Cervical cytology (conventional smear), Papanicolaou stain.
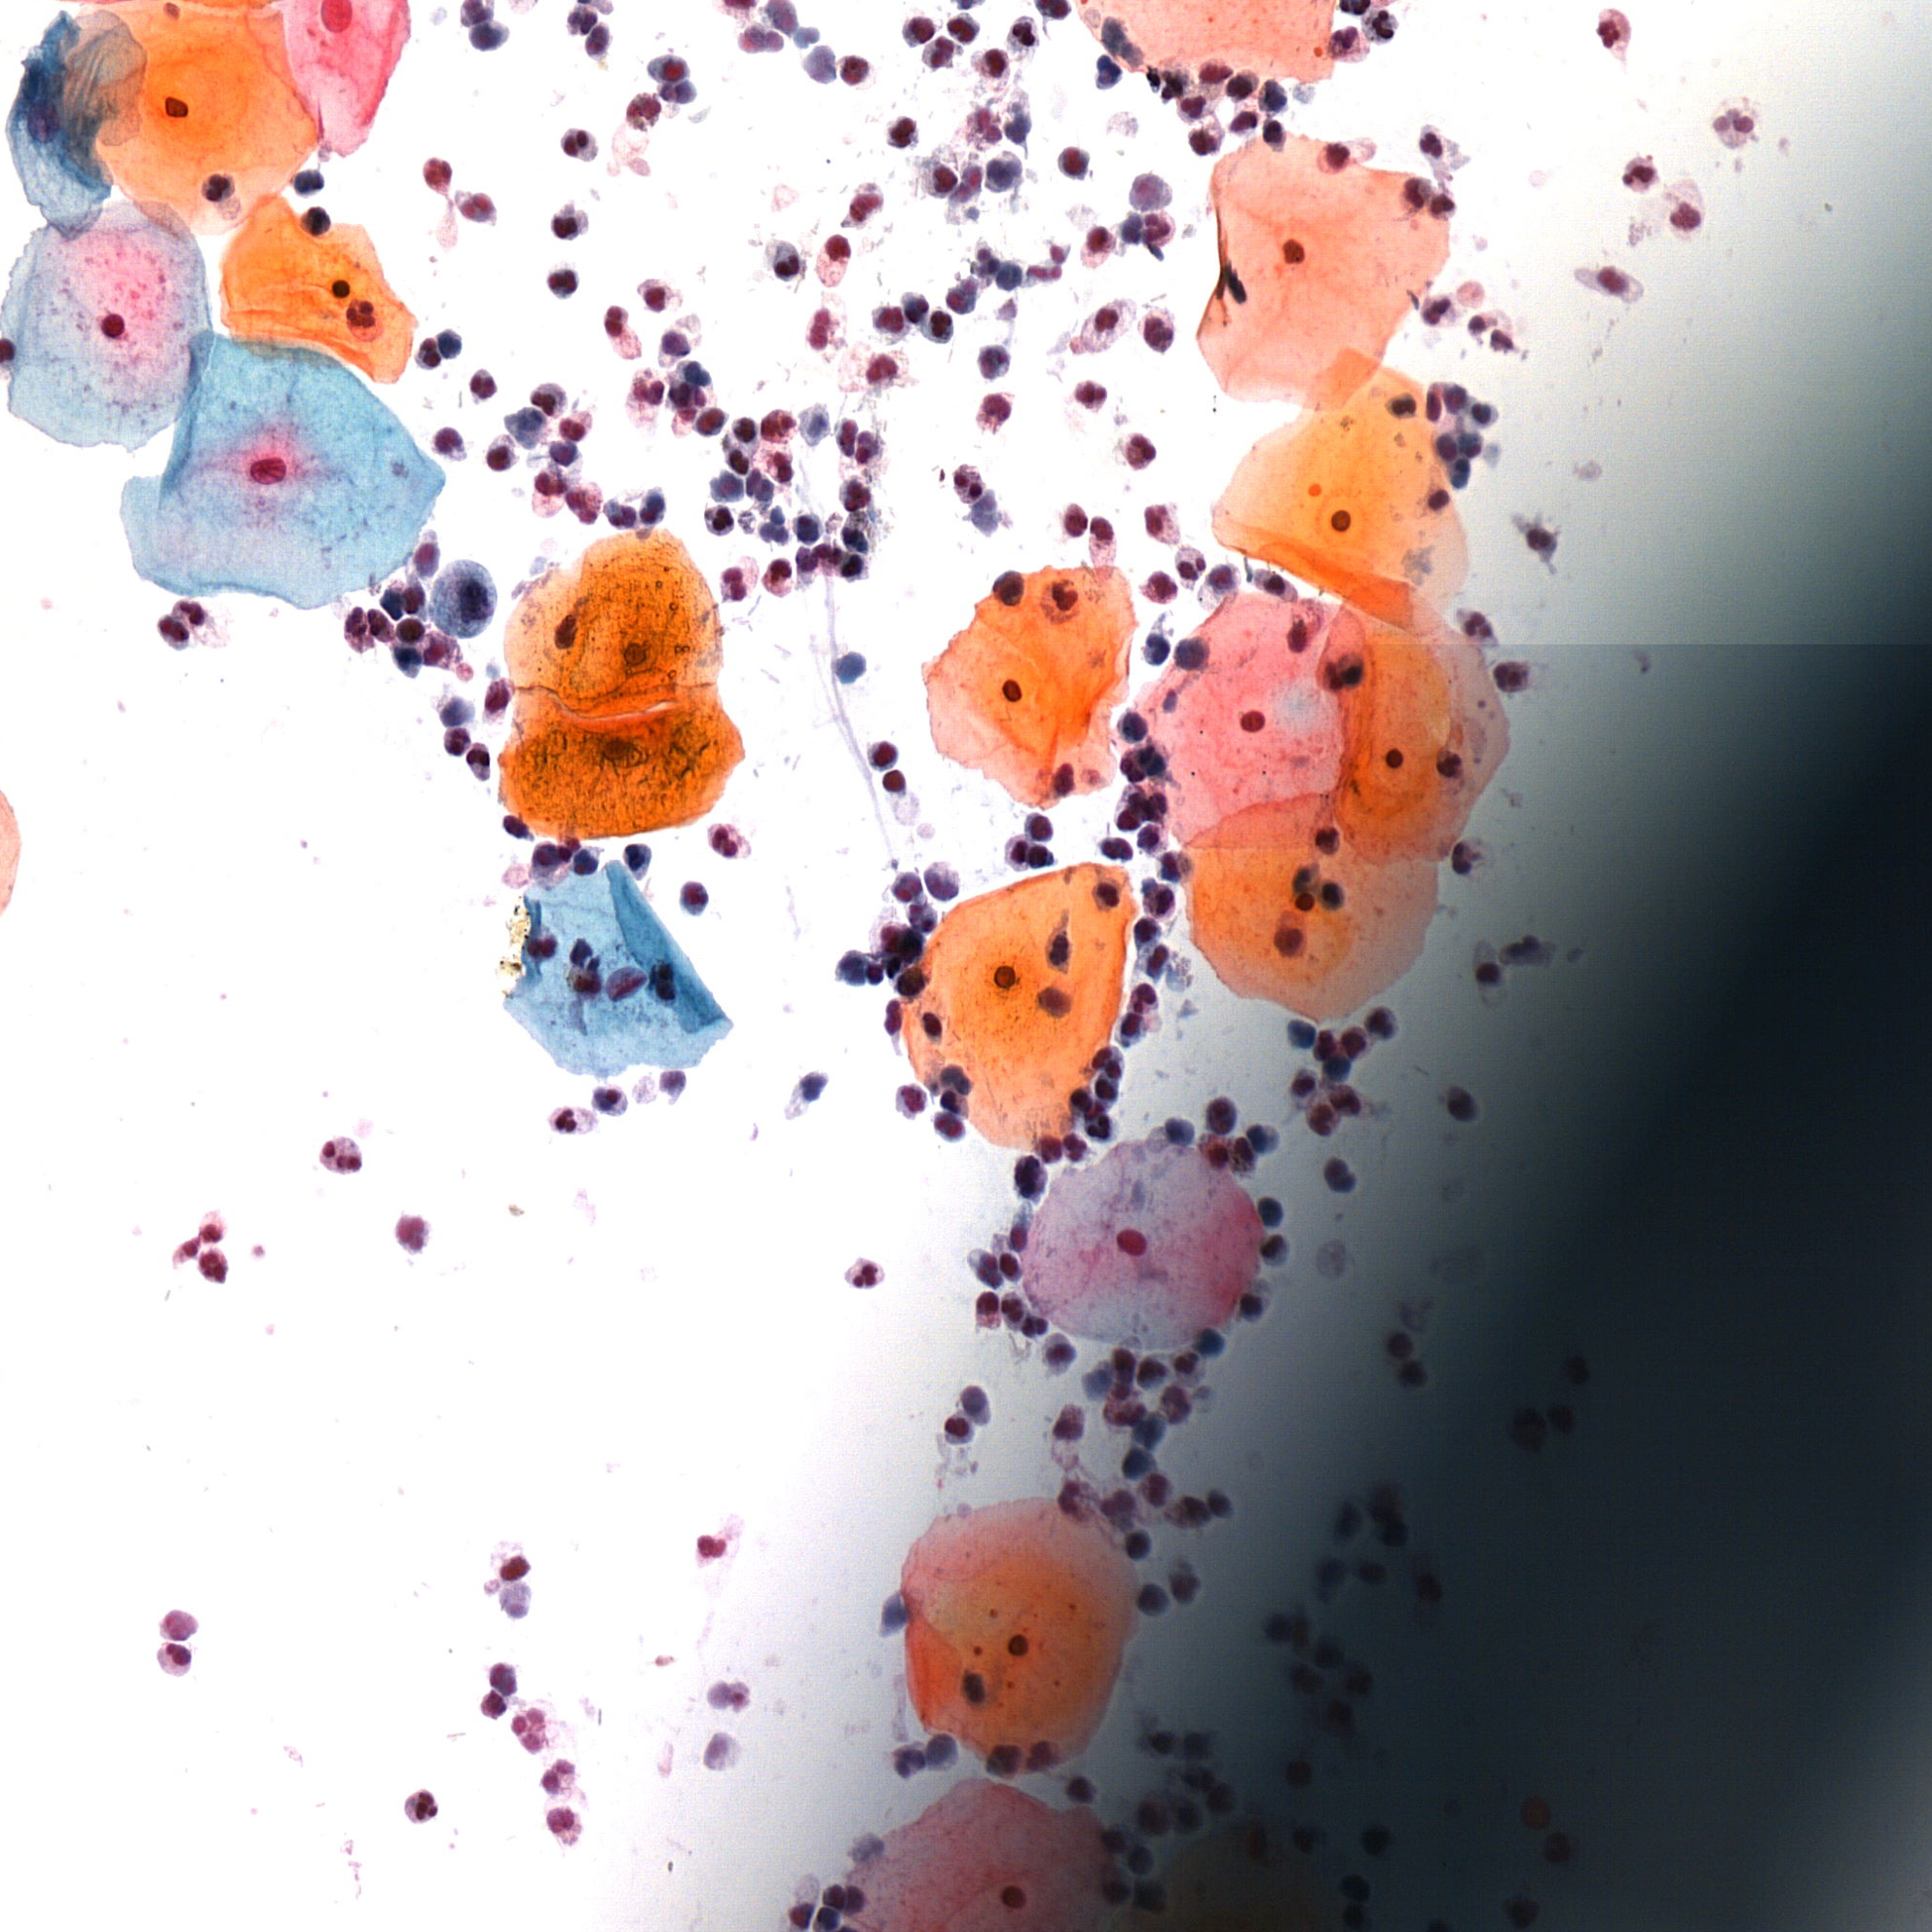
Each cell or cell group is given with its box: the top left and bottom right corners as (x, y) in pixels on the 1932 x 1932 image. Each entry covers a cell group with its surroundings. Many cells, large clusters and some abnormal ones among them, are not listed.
- (184, 119), (492, 434): normal, NILM
- (831, 474), (1236, 898): normal, NILM
- (429, 790), (810, 1167): abnormal epithelial cells
- (804, 1414), (1224, 1858): normal, NILM